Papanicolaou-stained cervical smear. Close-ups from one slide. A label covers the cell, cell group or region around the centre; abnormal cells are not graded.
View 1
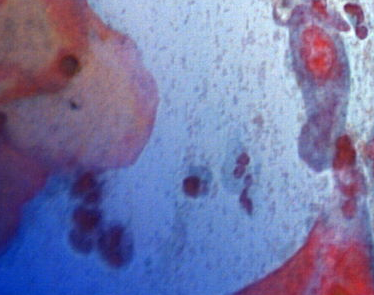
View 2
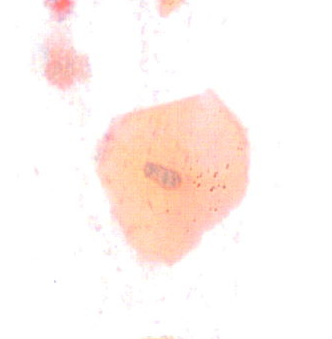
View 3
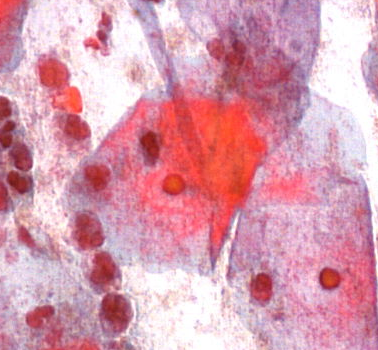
View 1: not interpretable
View 2: not interpretable
View 3: normal, NILM